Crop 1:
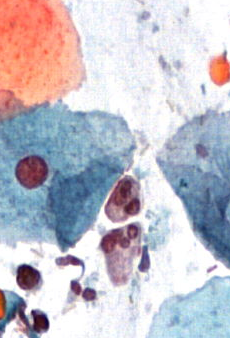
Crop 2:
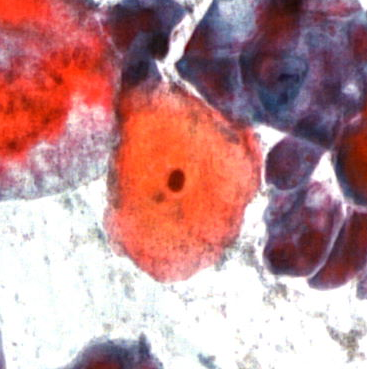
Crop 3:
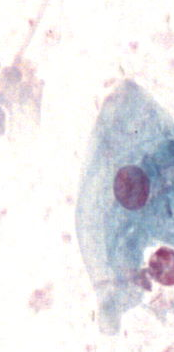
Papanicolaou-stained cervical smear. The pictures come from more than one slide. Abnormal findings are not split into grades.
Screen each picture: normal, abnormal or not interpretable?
Crop 1: normal cells (NILM)
Crop 2: normal cells (NILM)
Crop 3: normal cells (NILM)